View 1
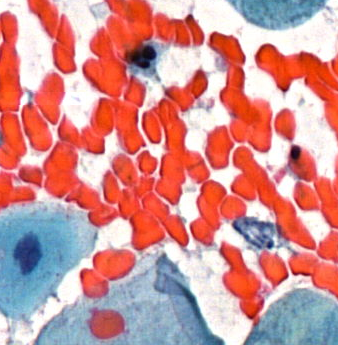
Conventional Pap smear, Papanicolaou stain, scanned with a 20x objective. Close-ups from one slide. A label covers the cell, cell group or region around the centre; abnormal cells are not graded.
Screening result: abnormal epithelial cells
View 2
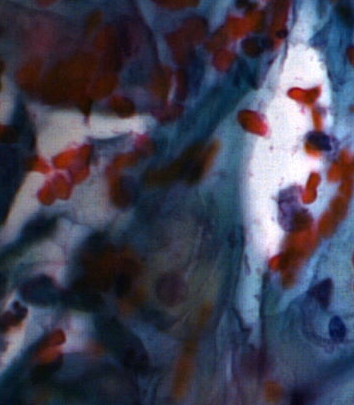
Screening result: no epithelial abnormality (NILM)
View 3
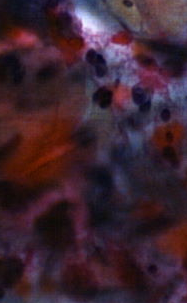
Screening result: not suitable for evaluation
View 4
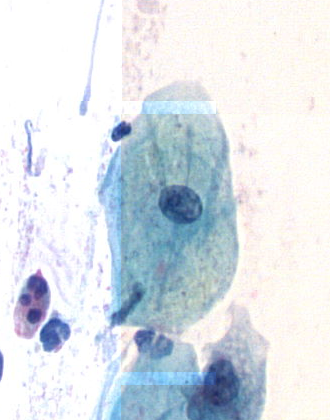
Screening result: no epithelial abnormality (NILM)
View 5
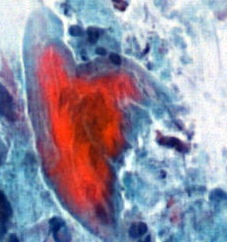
Screening result: abnormal epithelial cells
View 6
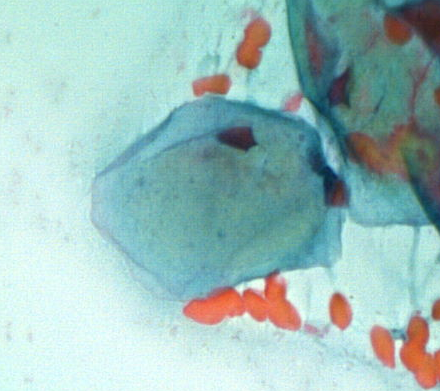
Screening result: no epithelial abnormality (NILM)